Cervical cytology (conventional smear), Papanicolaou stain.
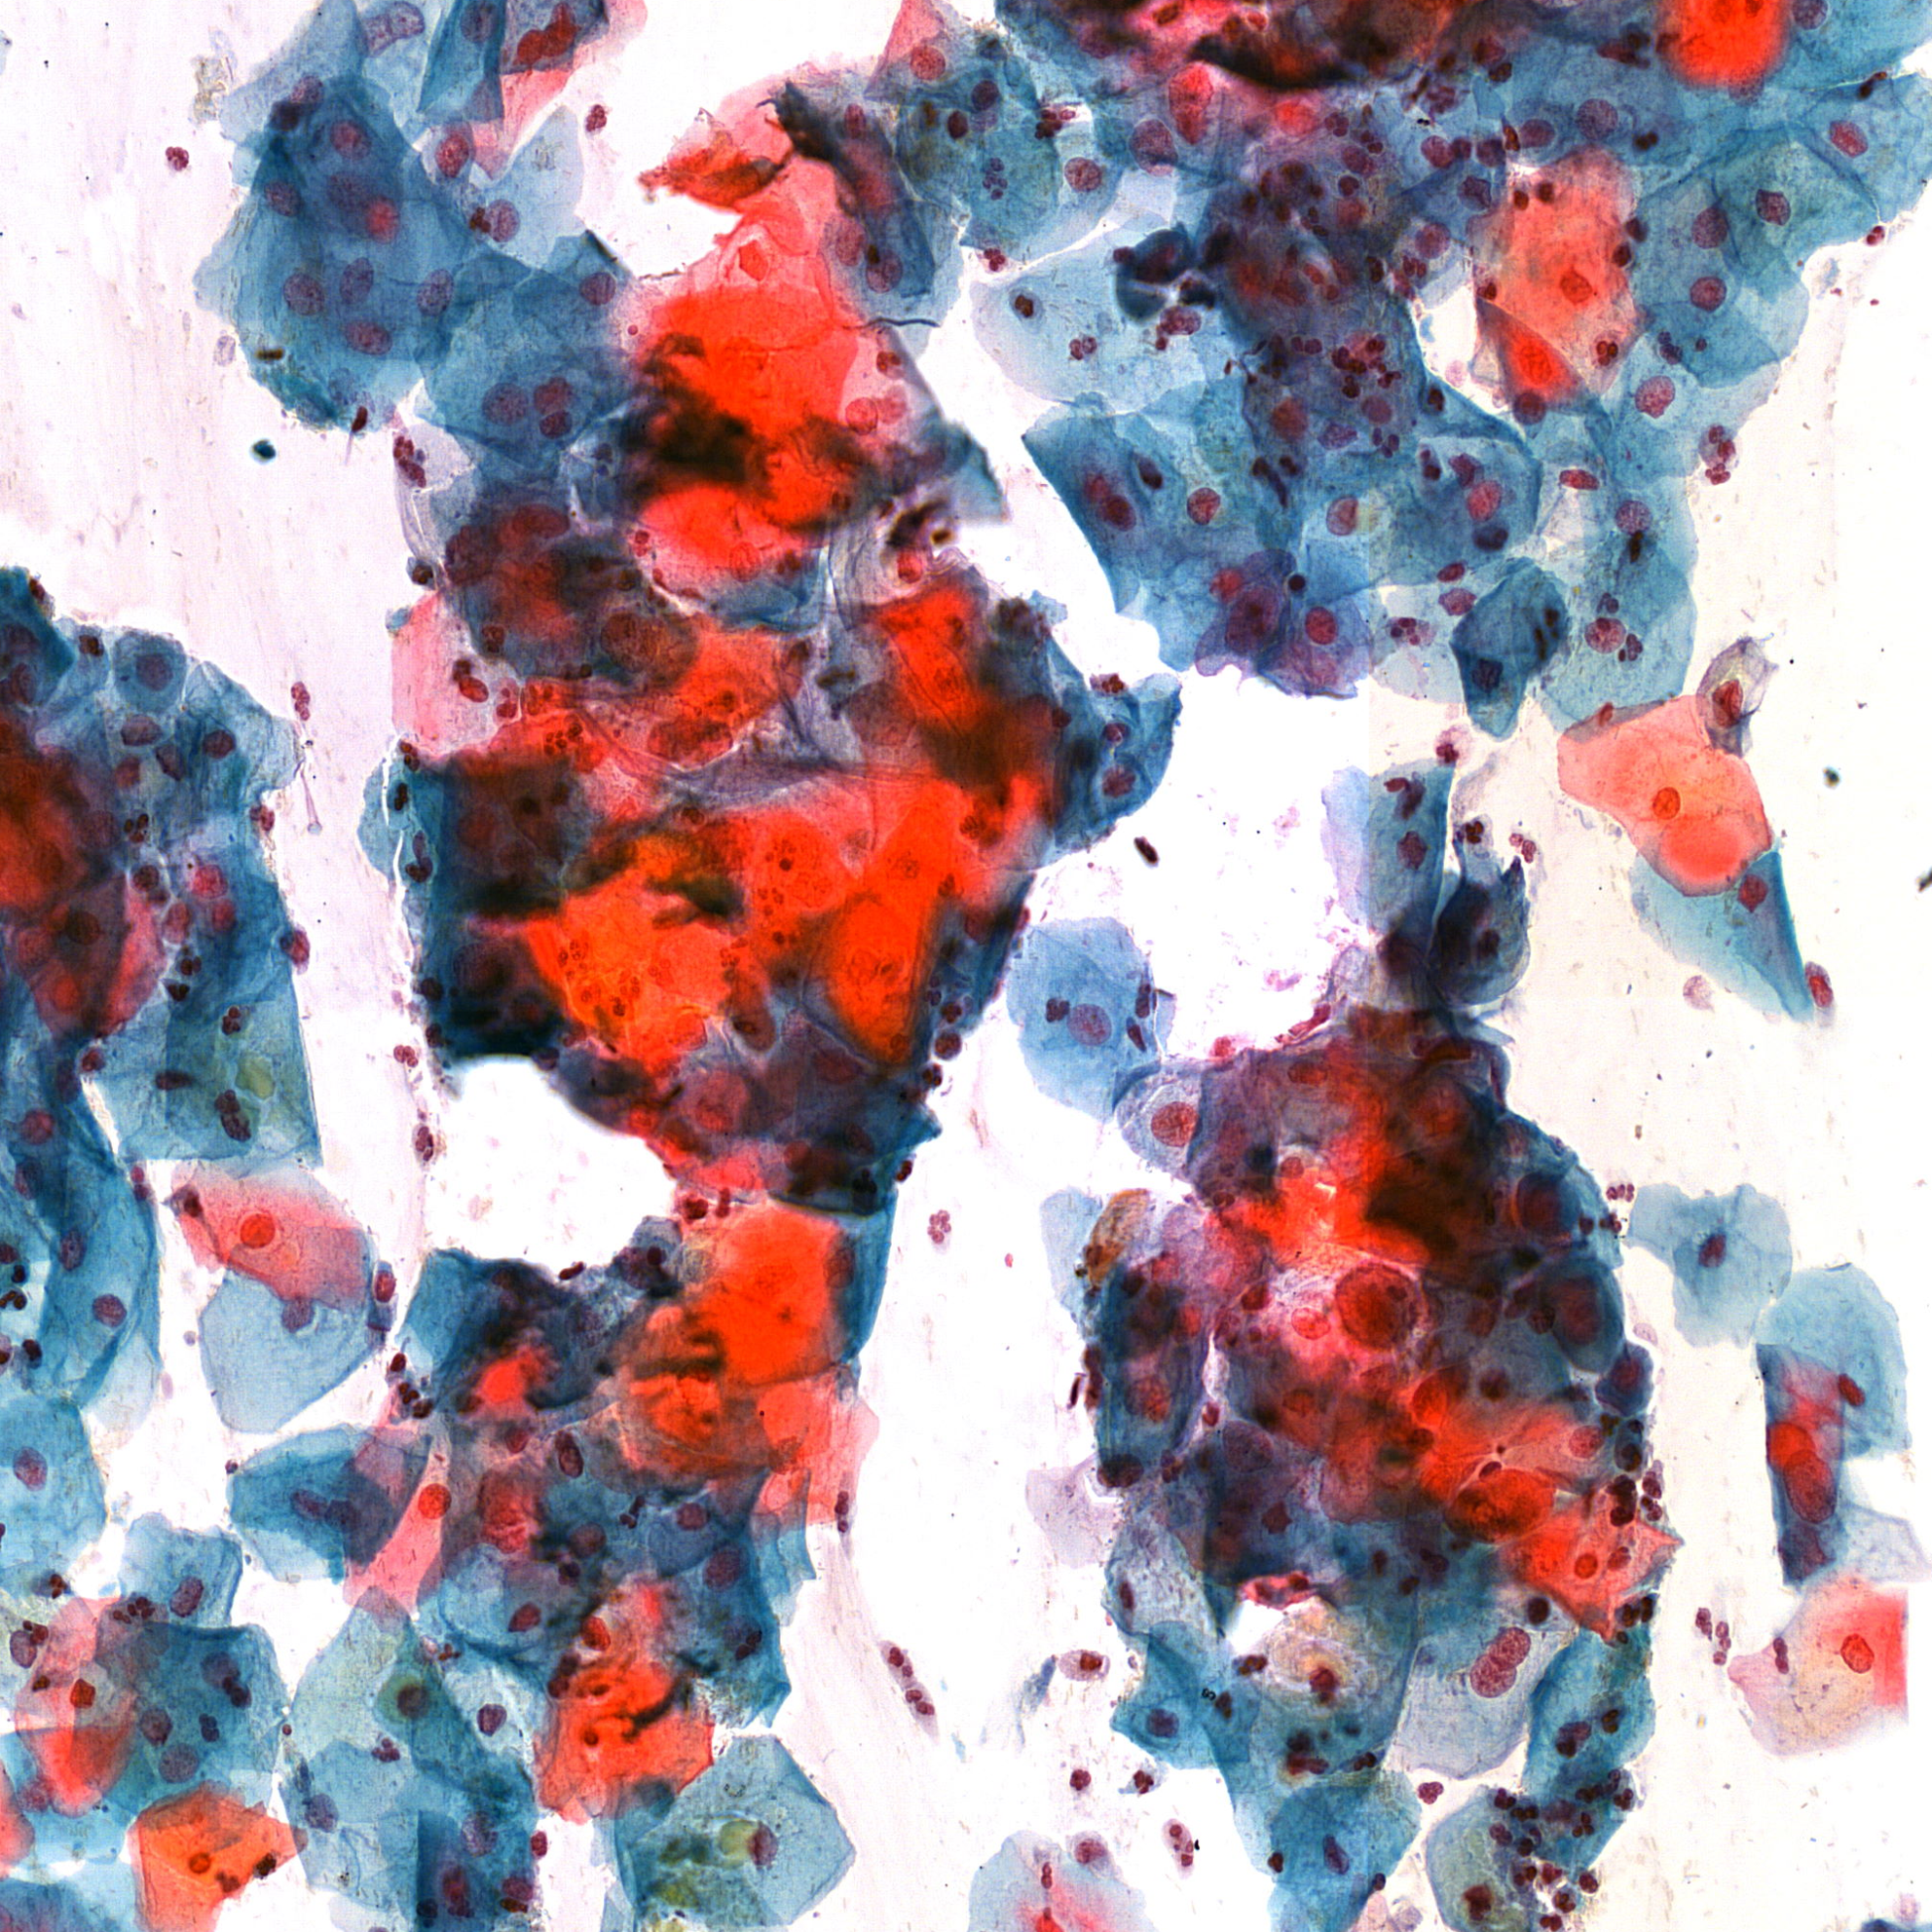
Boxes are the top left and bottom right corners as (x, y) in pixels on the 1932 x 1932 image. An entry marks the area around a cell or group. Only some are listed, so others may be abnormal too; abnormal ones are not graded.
Negative for intraepithelial lesion or malignancy (NILM): (910, 165), (1238, 458); (1247, 1508), (1497, 1814)